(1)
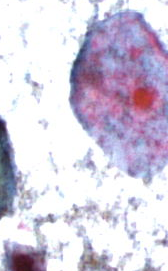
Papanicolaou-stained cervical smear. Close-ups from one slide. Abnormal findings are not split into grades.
Interpretation: unsuitable for assessment.
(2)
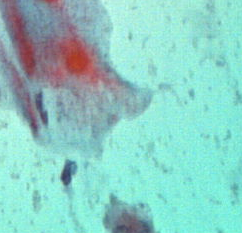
Normal cells (NILM).
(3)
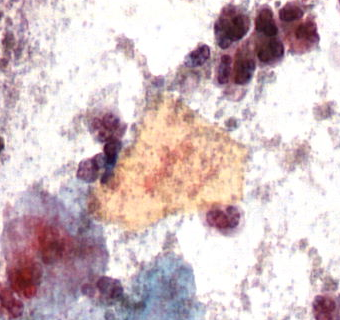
Unsuitable for assessment.
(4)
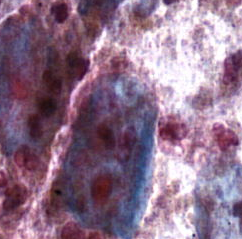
Unsuitable for assessment.
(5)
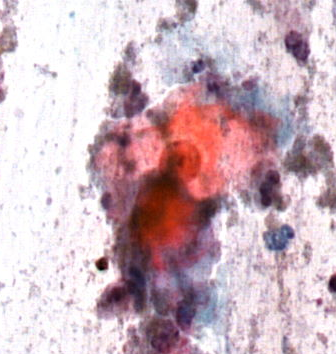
Interpretation: normal cells (NILM).
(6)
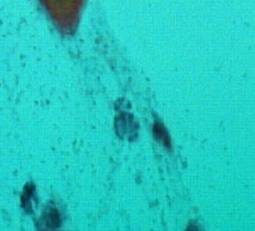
Classified as unsuitable for assessment.